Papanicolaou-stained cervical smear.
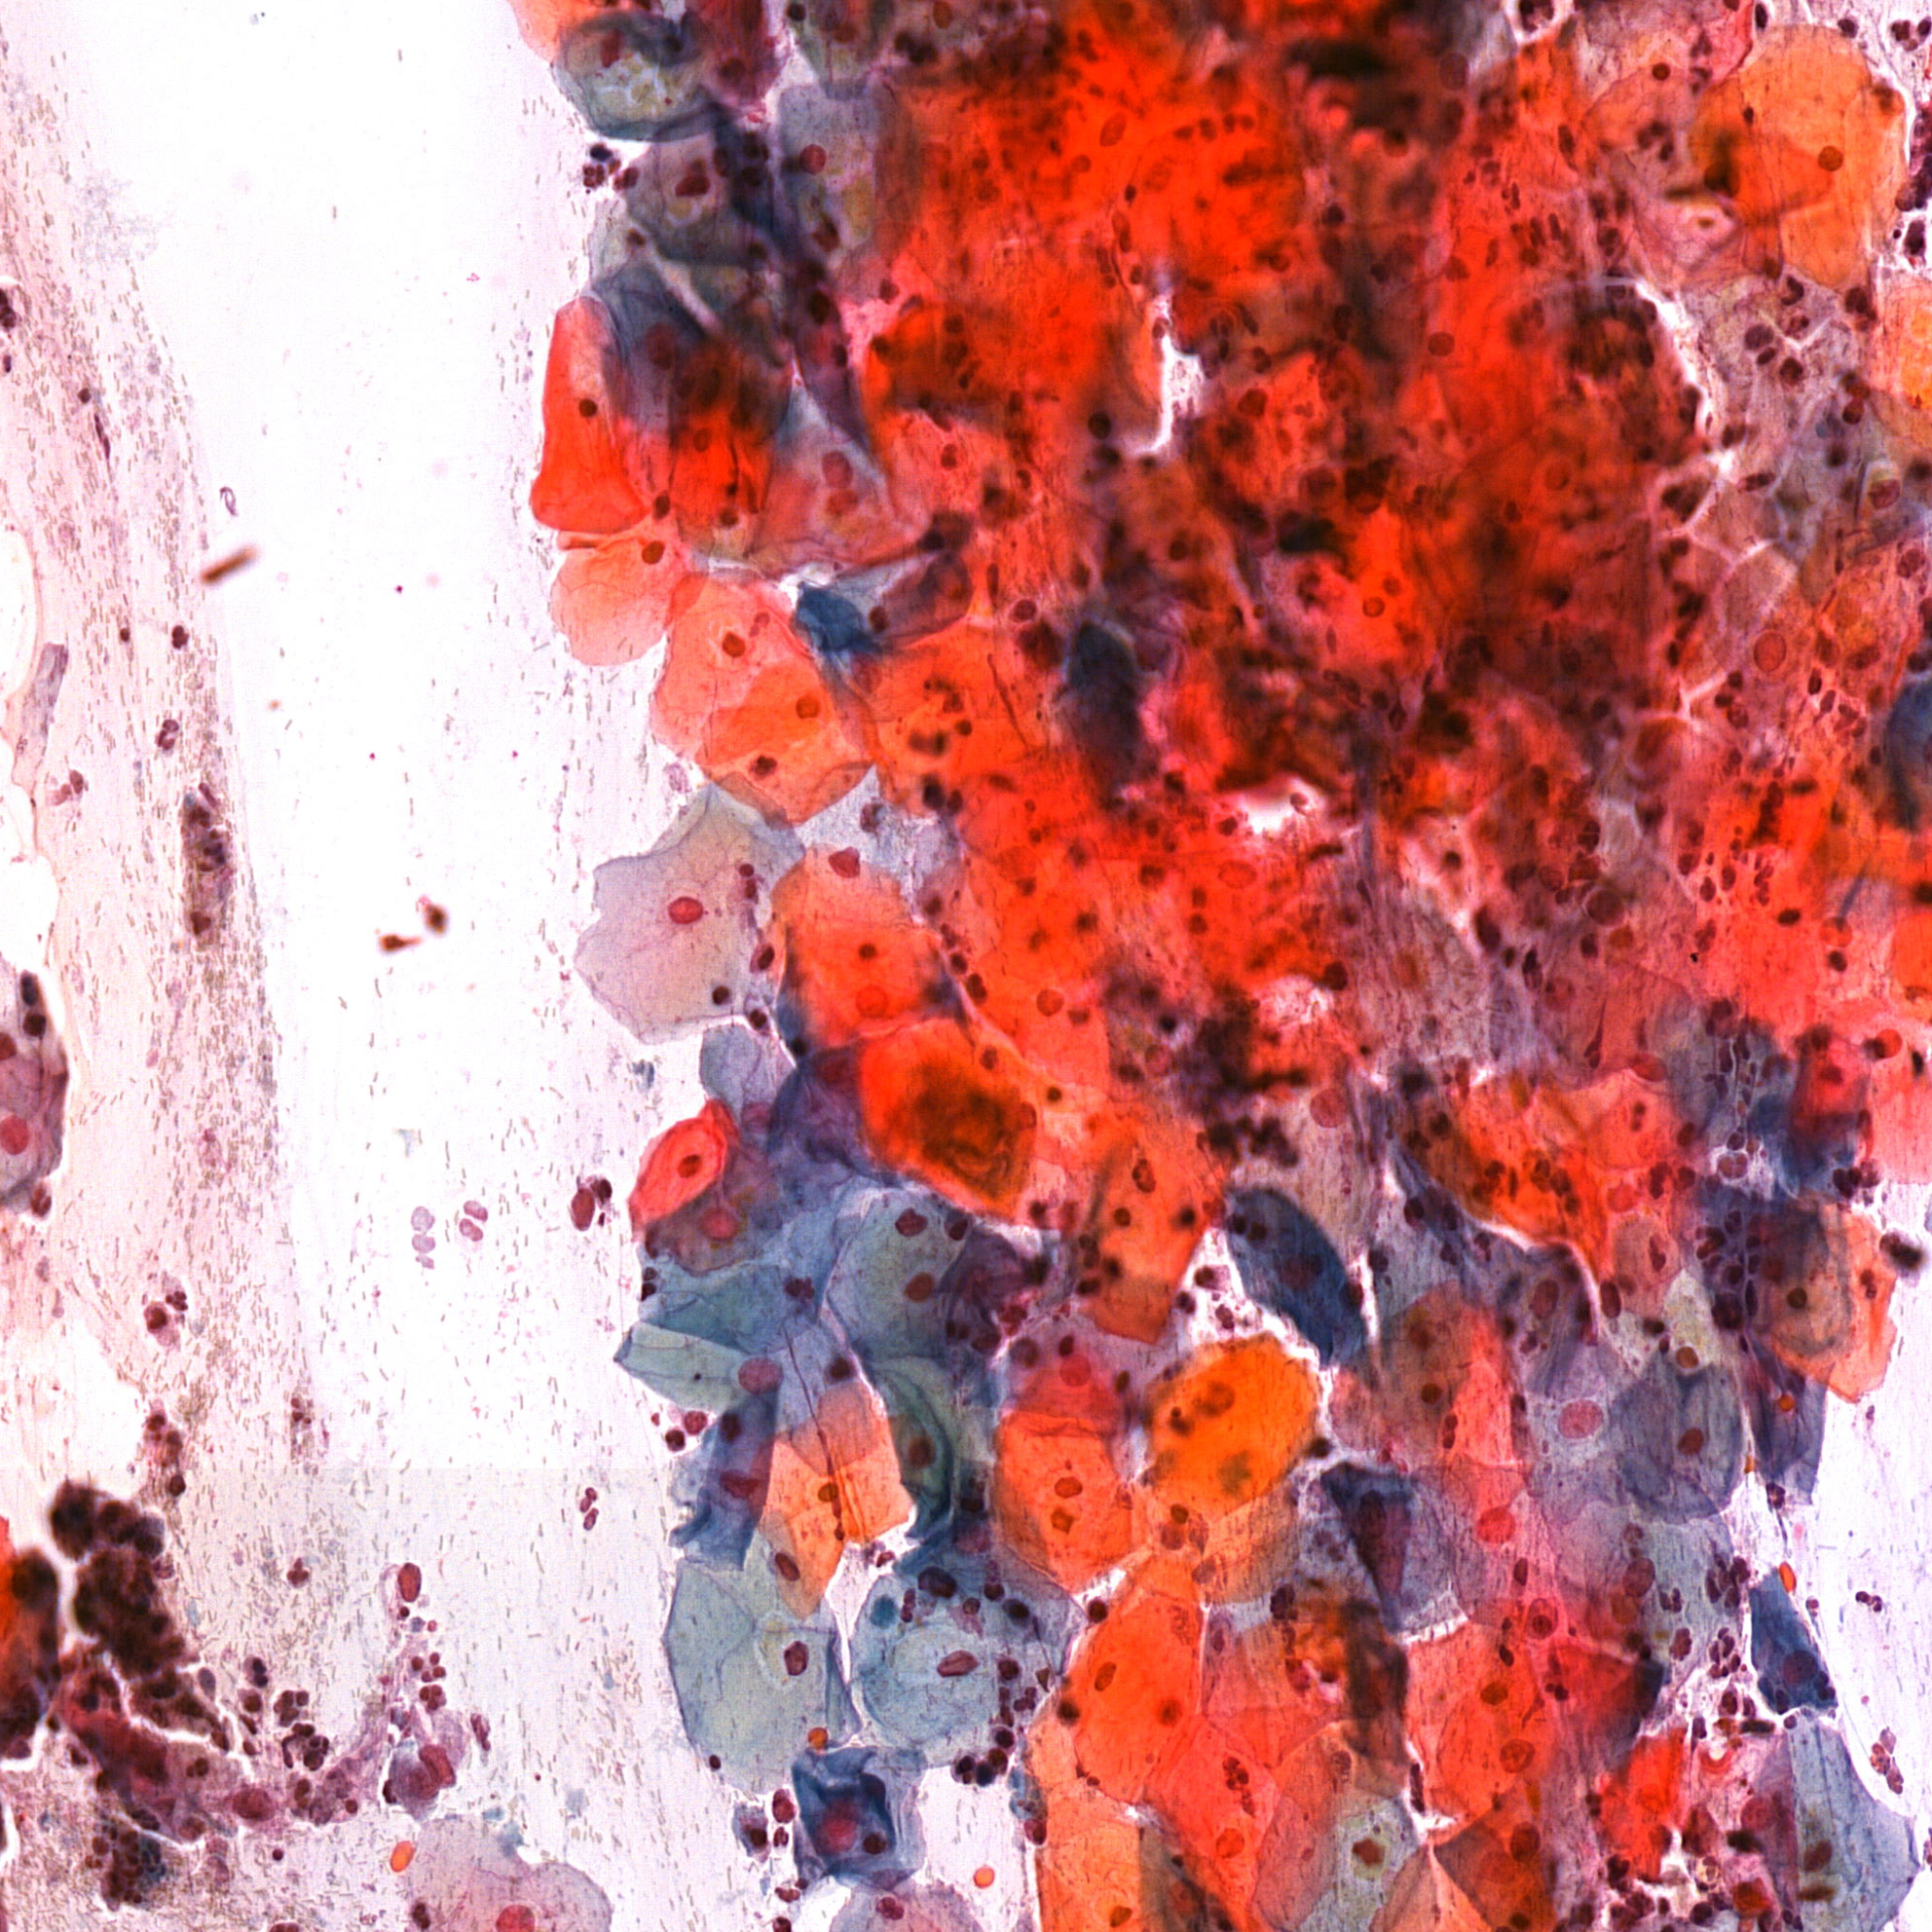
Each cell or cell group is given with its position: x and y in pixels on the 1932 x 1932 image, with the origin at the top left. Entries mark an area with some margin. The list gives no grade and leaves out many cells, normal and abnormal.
1. Normal, NILM: x=642, y=62
2. Normal, NILM: x=632, y=353
3. Not interpretable: x=1106, y=650
4. Normal, NILM: x=689, y=911
5. Normal, NILM: x=31, y=1102
6. Normal, NILM: x=1349, y=1843
7. Not interpretable: x=507, y=1882